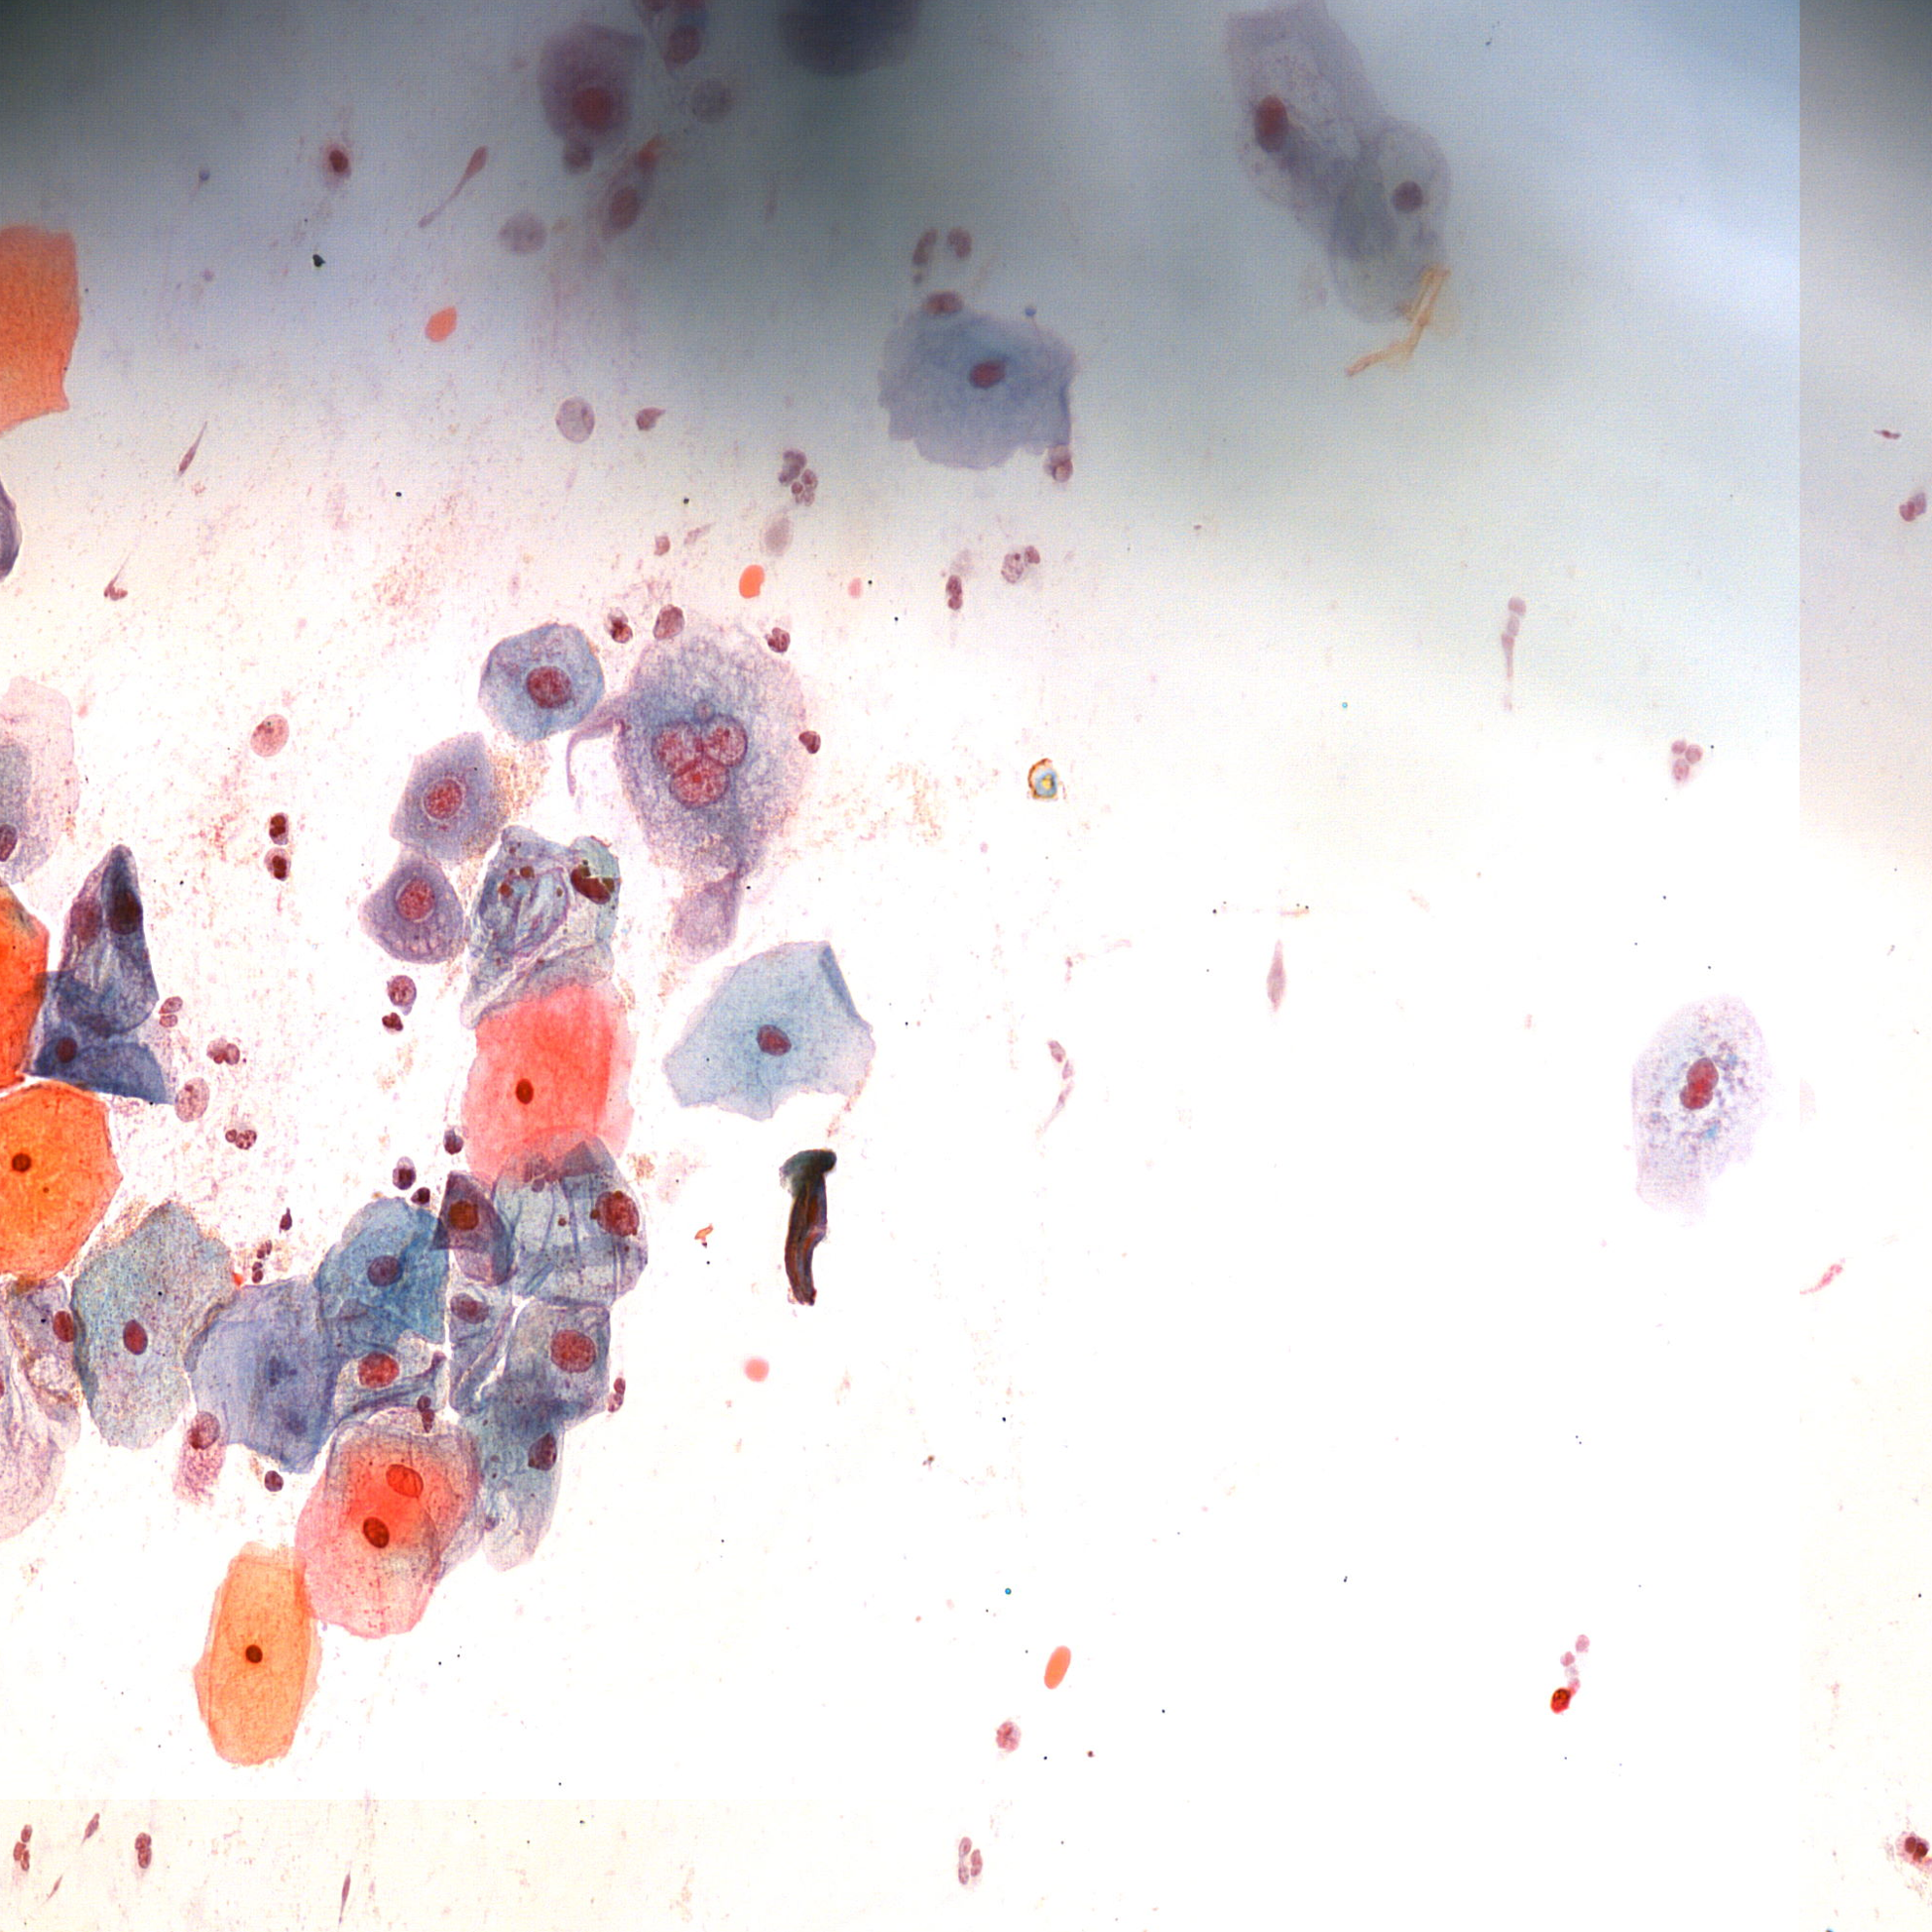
Digitized Pap smear, conventional preparation.
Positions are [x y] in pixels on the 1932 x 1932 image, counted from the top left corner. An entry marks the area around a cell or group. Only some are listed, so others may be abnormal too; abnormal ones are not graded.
Abnormal cells (epithelial cell abnormality): [737 766]; [553 1078]; [395 1496]
Normal cells (NILM): [267 1657]